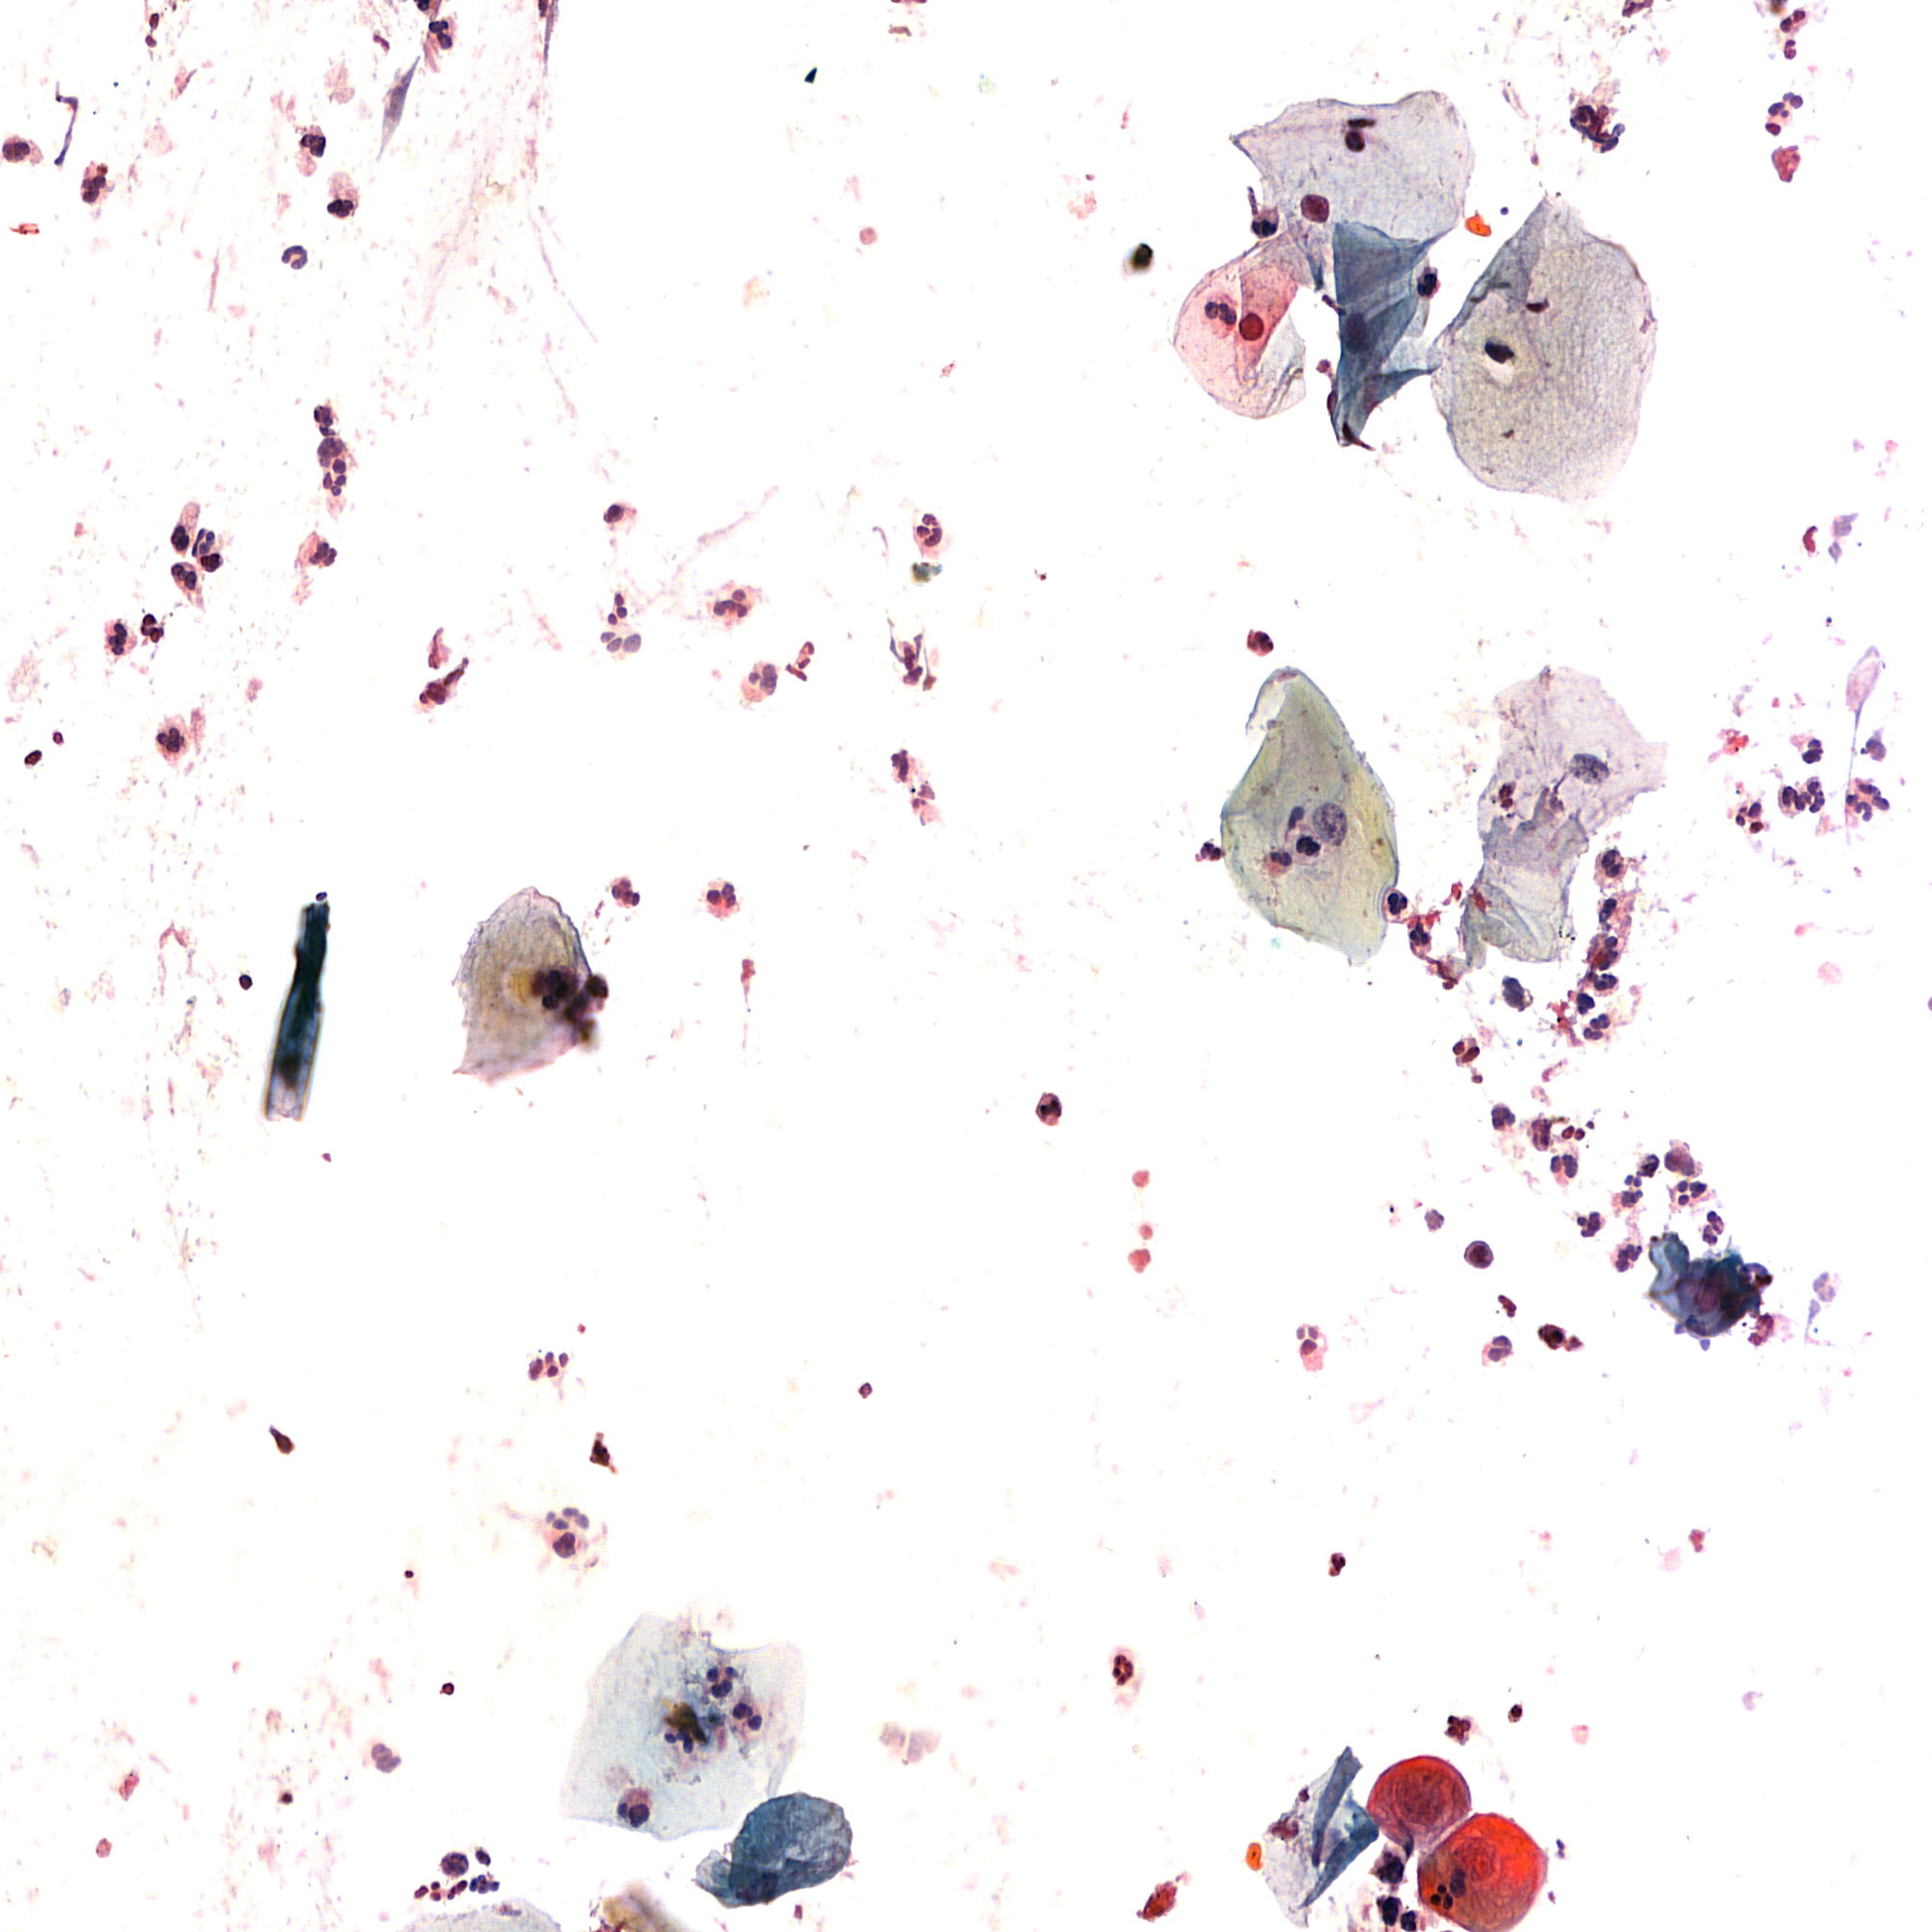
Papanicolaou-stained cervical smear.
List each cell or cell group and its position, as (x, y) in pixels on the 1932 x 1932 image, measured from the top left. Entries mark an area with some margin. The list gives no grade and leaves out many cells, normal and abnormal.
Normal, NILM at (1542, 350)
Normal, NILM at (1568, 766)
Normal, NILM at (1319, 823)
Epithelial cell abnormality at (1480, 1869)